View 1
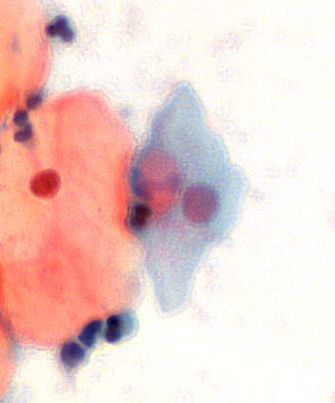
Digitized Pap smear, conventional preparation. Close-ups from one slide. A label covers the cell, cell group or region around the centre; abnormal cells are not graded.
Screening result: unsuitable for assessment
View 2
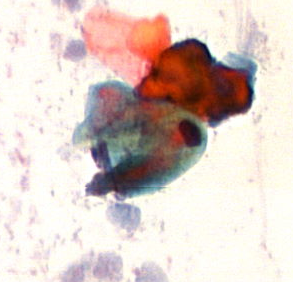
Screening result: unsuitable for assessment
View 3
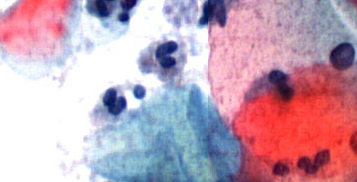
Screening result: unsuitable for assessment
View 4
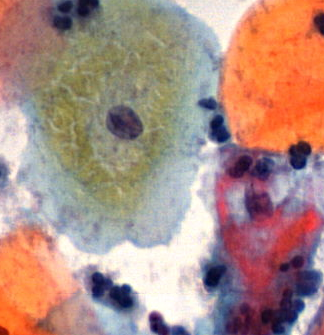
Screening result: normal cells (NILM)
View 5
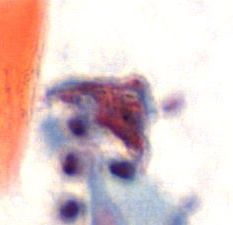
Screening result: unsuitable for assessment